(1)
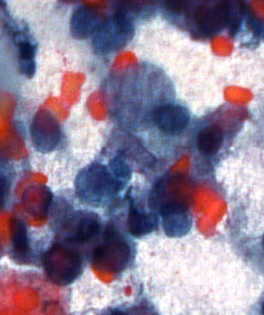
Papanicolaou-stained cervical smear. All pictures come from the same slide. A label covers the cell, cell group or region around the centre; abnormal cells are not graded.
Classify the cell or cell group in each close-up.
Read as abnormal epithelial cells.
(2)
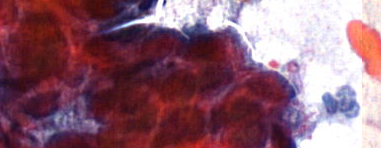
Abnormal epithelial cells.
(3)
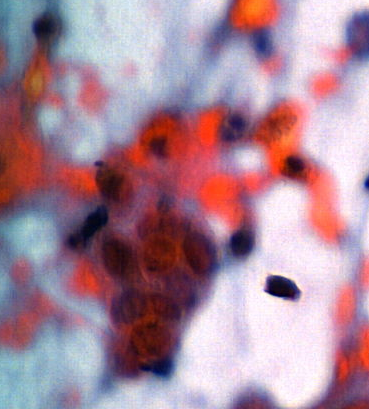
Abnormal epithelial cells.
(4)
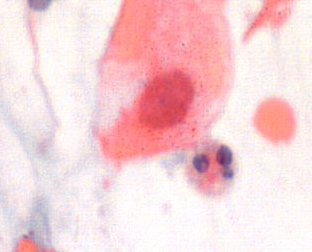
Seen here: abnormal epithelial cells.